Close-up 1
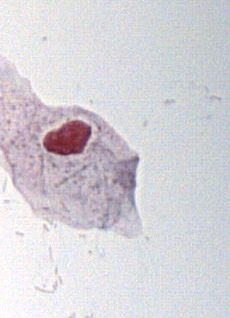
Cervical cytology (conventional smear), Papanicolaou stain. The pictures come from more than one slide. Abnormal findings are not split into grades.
Classified as abnormal epithelial cells.
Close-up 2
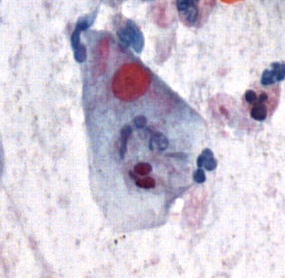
Classified as no epithelial abnormality (NILM).
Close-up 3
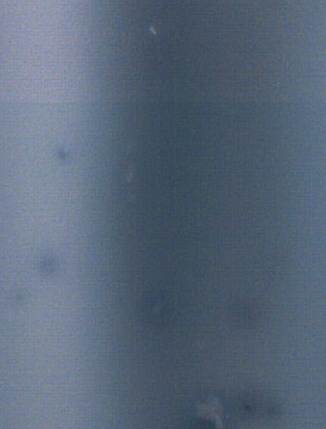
Read as not suitable for evaluation.
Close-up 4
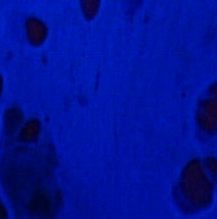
Not suitable for evaluation.